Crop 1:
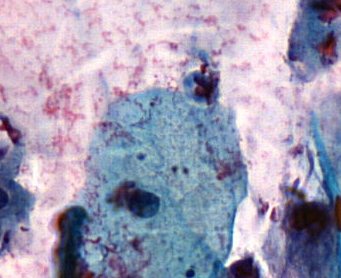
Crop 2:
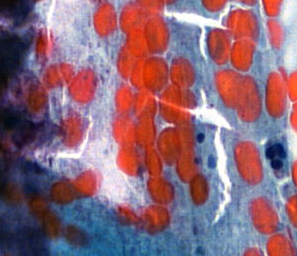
Conventional Pap smear, Papanicolaou stain, scanned with a 20x objective.
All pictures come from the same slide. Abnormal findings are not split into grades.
Crop 1: normal cells (NILM)
Crop 2: unsuitable for assessment